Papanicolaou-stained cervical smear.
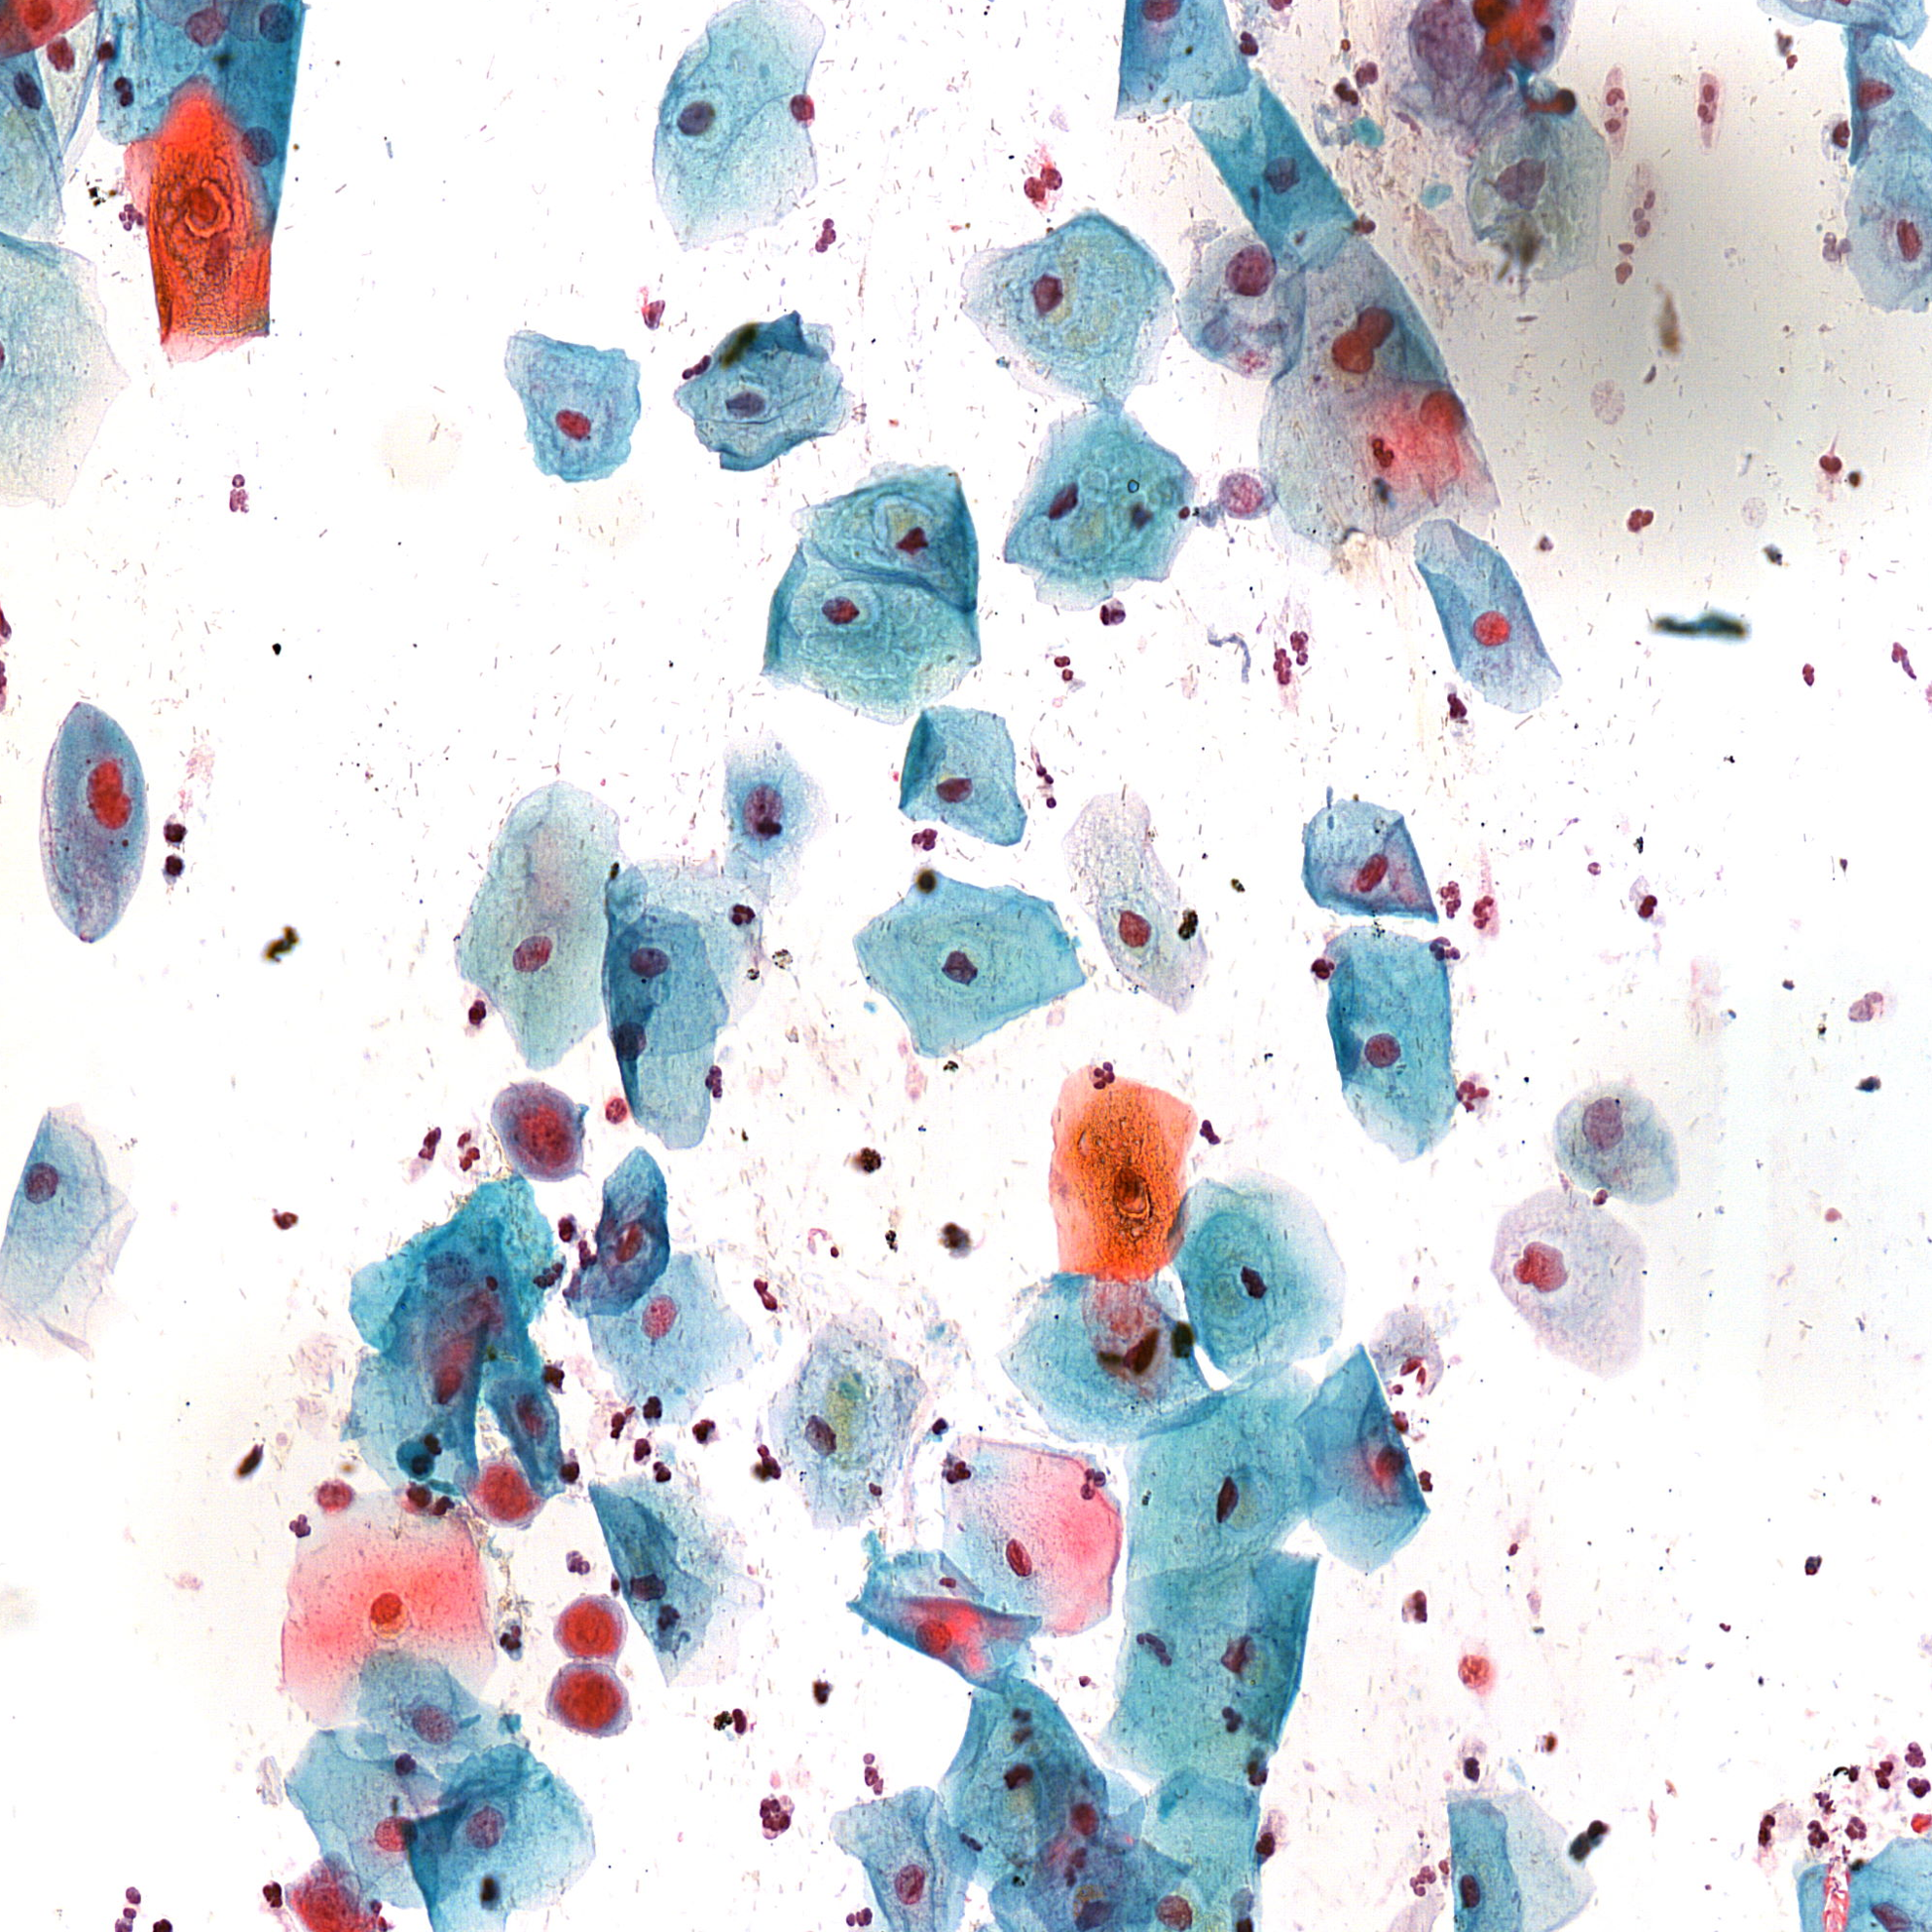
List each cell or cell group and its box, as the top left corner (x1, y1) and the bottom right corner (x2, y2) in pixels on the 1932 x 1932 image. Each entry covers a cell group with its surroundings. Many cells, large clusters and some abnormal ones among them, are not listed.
- x1=908, y1=126, x2=1249, y2=484: no epithelial abnormality (NILM)
- x1=1190, y1=212, x2=1404, y2=444: epithelial cell abnormality
- x1=670, y1=380, x2=1064, y2=796: no epithelial abnormality (NILM)
- x1=1473, y1=1013, x2=1766, y2=1291: epithelial cell abnormality